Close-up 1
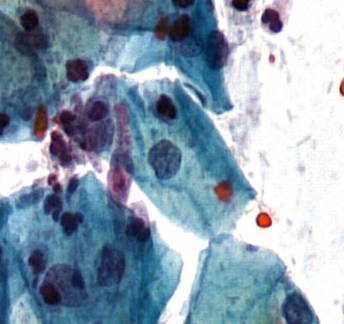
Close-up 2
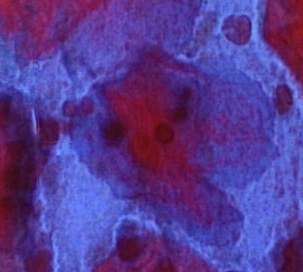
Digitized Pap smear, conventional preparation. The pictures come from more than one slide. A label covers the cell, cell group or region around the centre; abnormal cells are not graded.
Close-up 1: abnormal epithelial cells
Close-up 2: normal, NILM